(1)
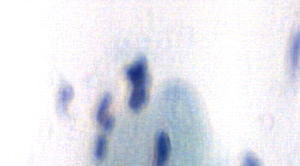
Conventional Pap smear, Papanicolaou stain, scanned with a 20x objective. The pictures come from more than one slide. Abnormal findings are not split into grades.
Interpretation: unsuitable for assessment.
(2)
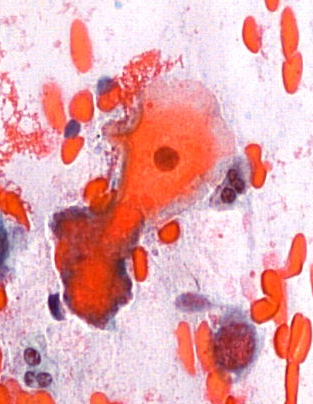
Interpretation: no epithelial abnormality (NILM).
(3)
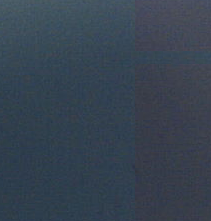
Interpretation: unsuitable for assessment.
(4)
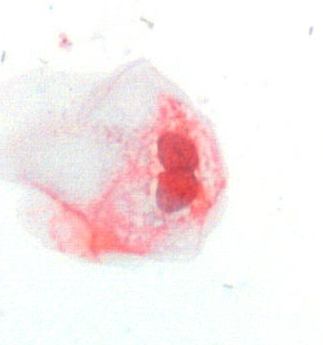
Seen here: no epithelial abnormality (NILM).
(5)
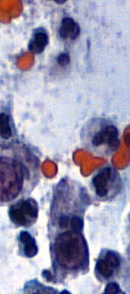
Interpretation: unsuitable for assessment.
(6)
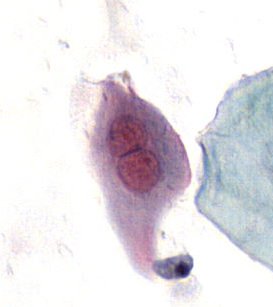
Seen here: epithelial cell abnormality.
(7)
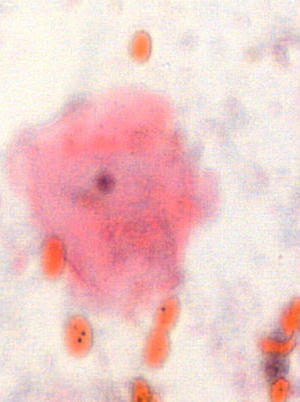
Classified as unsuitable for assessment.
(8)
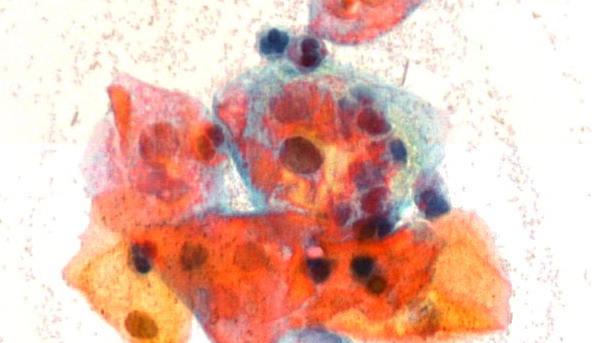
Interpretation: epithelial cell abnormality.